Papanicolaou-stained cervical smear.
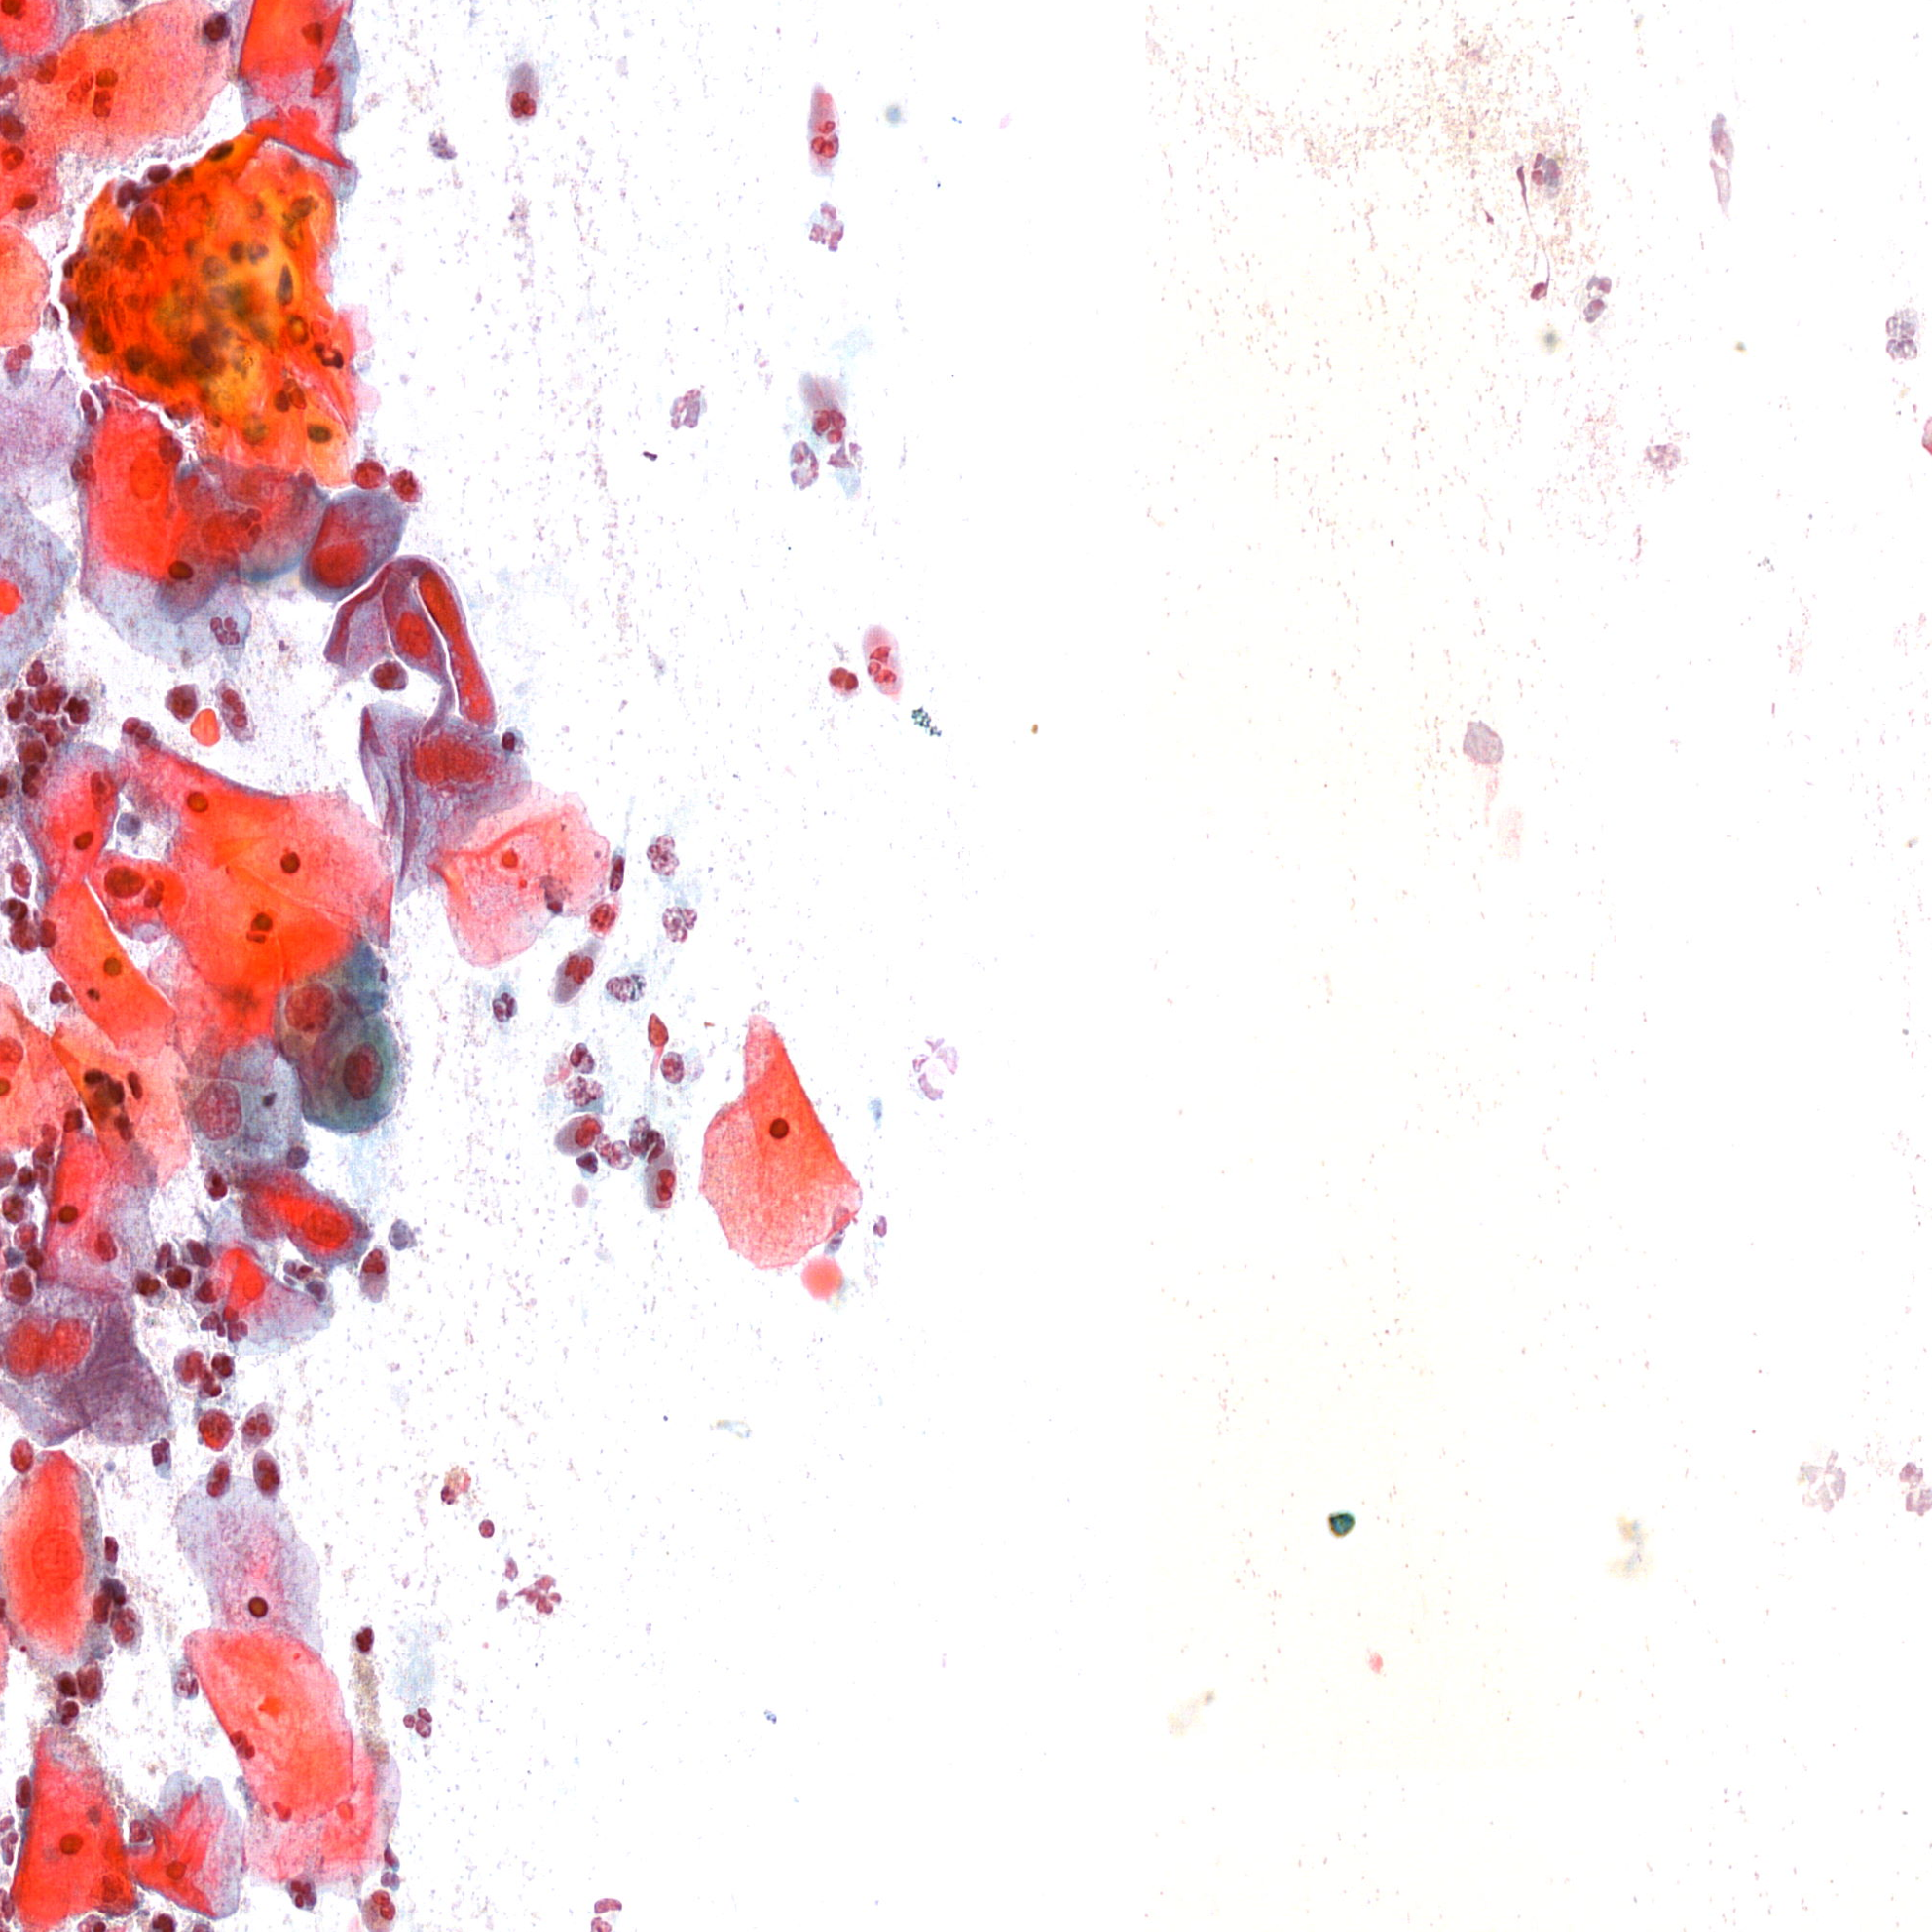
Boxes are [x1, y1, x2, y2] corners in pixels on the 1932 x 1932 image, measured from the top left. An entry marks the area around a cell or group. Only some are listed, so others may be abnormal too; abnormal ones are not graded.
Epithelial cell abnormality at [0, 1356, 212, 1733]